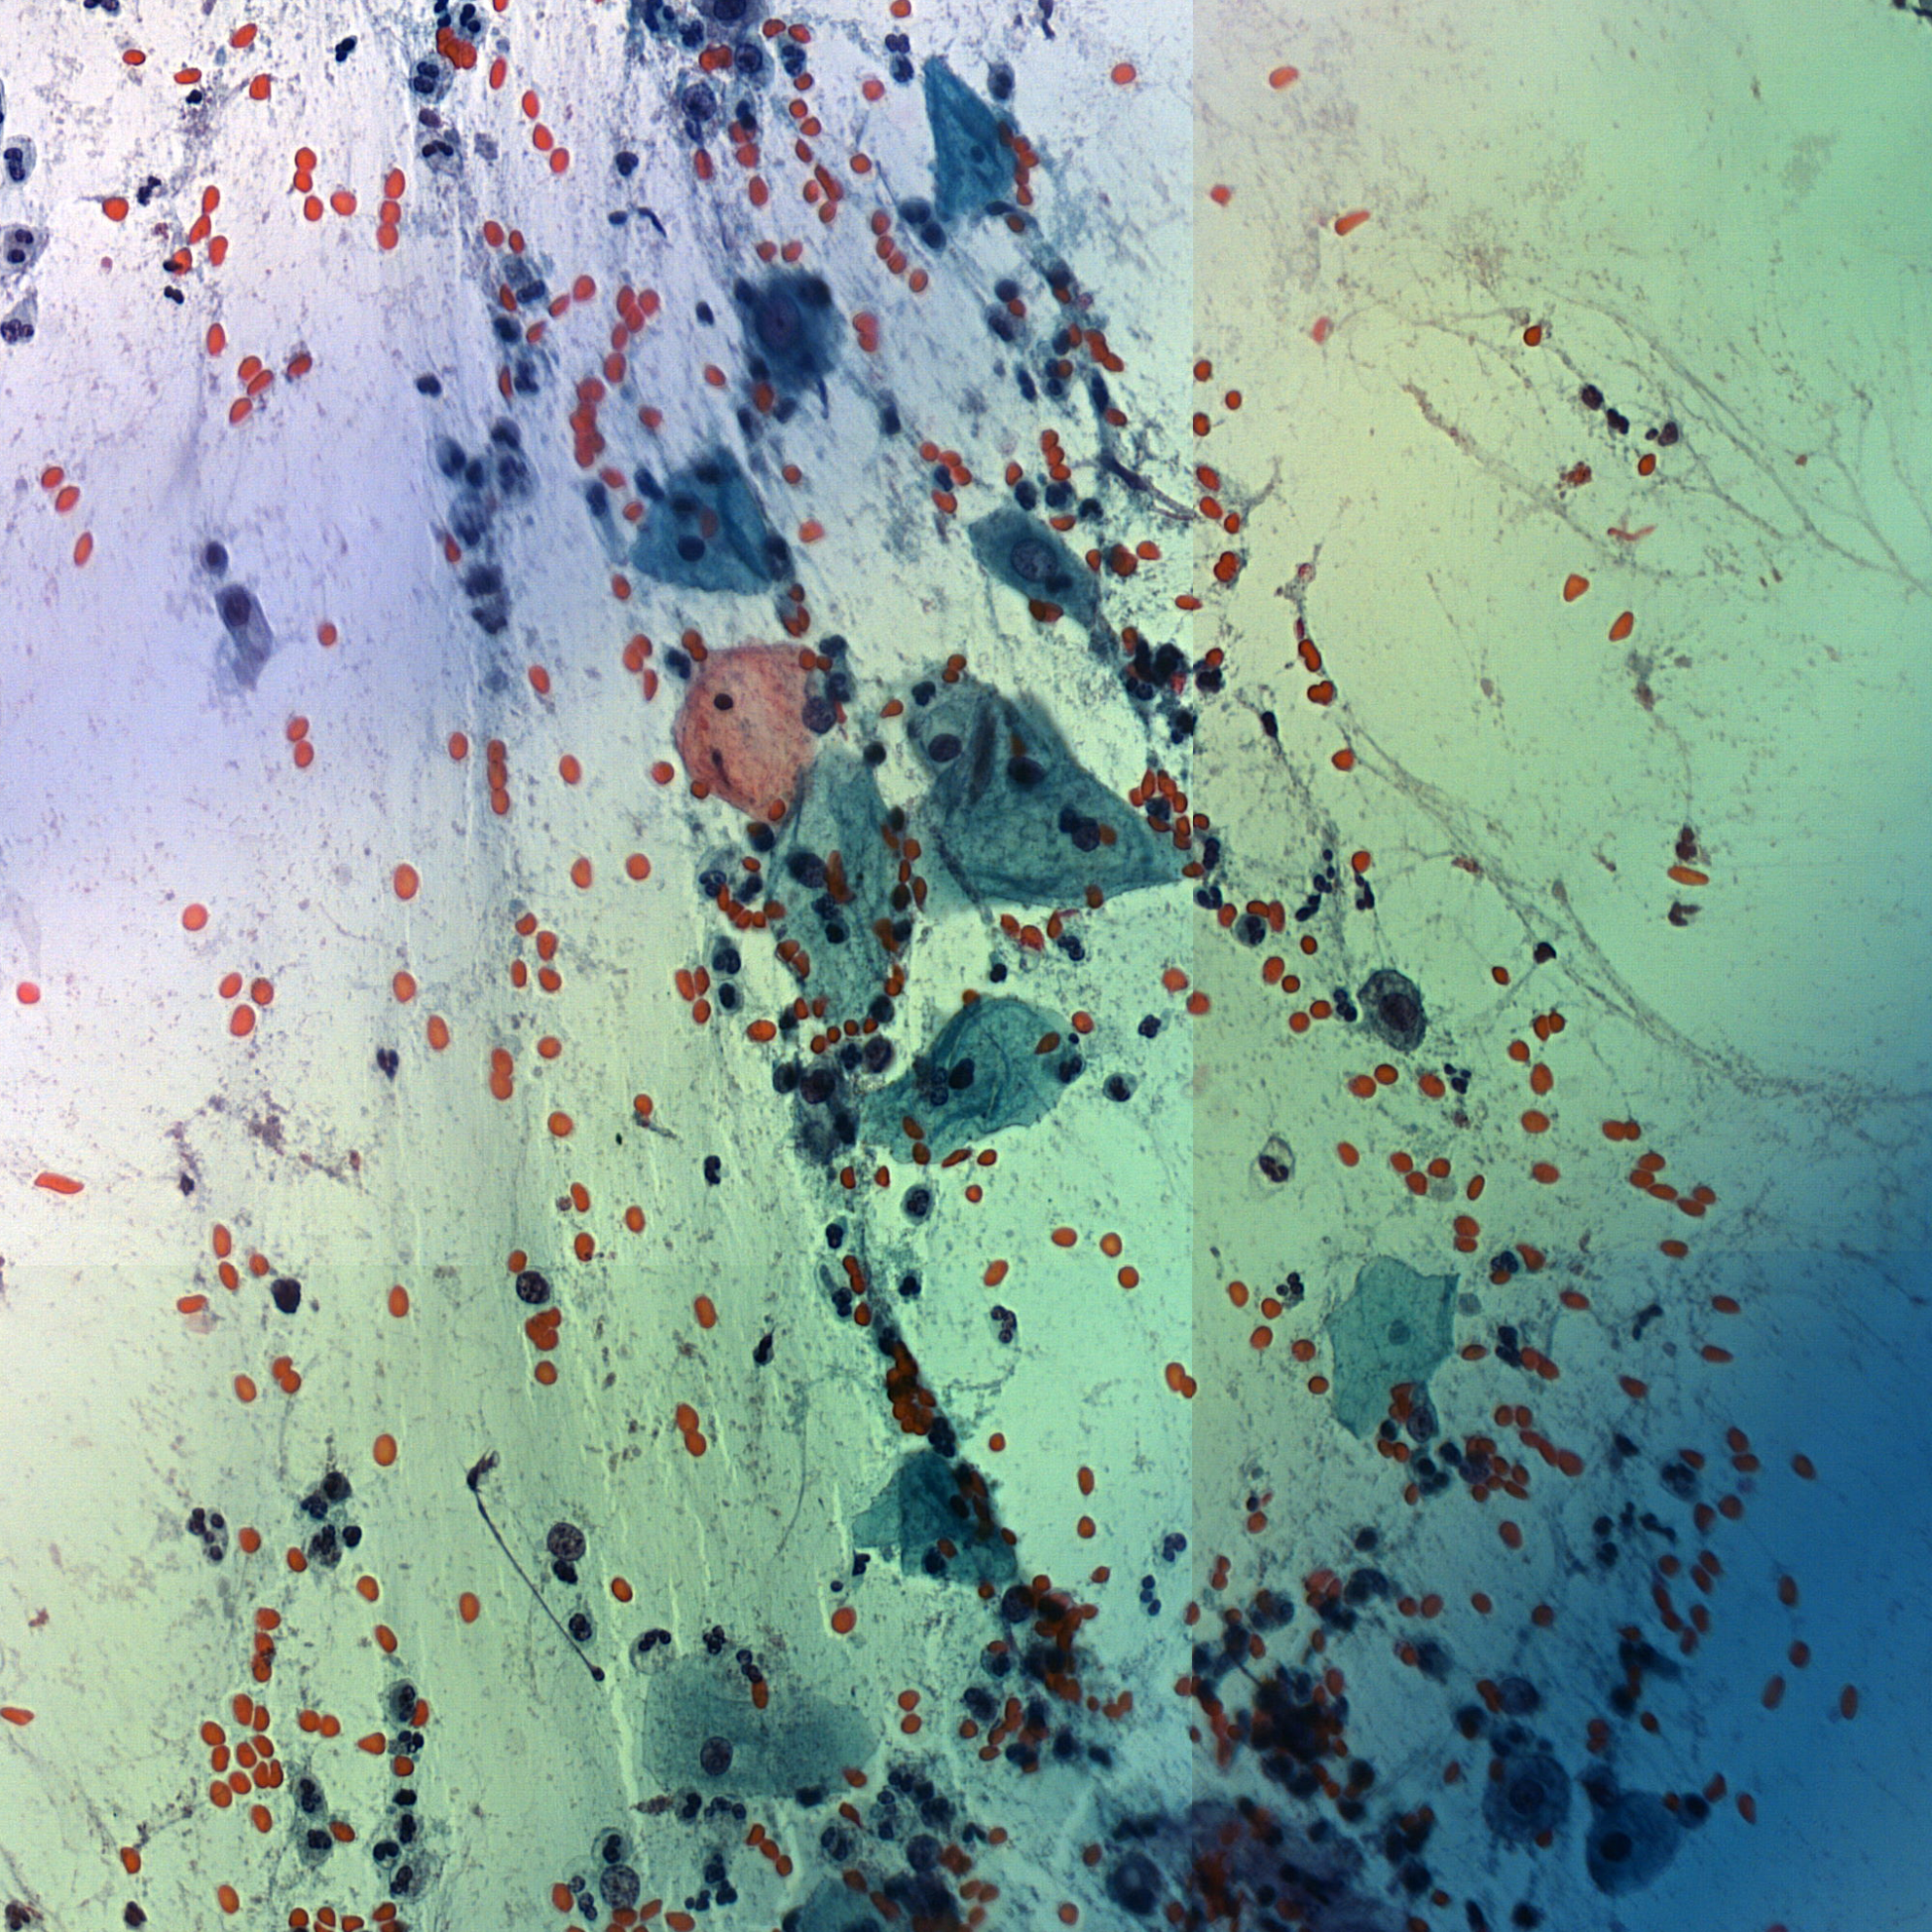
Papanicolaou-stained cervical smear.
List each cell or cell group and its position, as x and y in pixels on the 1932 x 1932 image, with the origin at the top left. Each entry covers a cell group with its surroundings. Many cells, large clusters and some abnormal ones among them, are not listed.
Negative for intraepithelial lesion or malignancy (NILM): x=970, y=147; x=712, y=531; x=1052, y=791; x=925, y=1520; x=759, y=1716
Not suitable for evaluation: x=789, y=331; x=1430, y=1730; x=1653, y=1853; x=834, y=1917